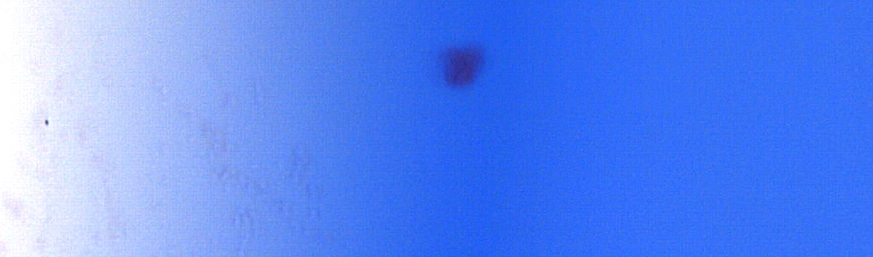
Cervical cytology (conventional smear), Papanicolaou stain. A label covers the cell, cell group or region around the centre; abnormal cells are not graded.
Classified as not interpretable.